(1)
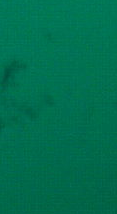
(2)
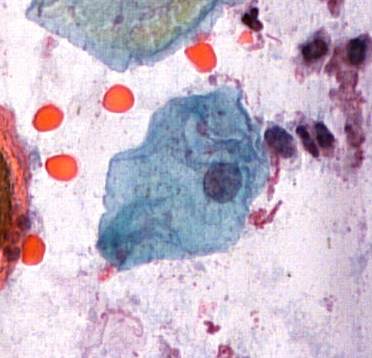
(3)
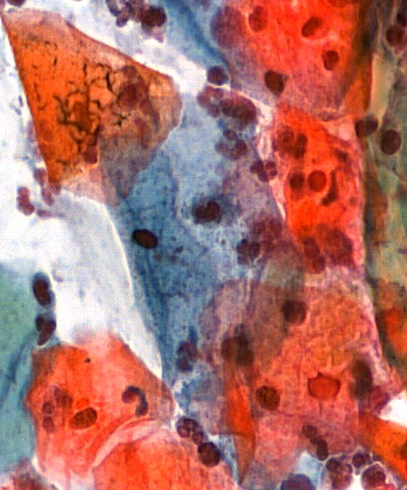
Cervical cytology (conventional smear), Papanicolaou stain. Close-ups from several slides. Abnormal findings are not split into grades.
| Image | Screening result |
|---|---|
| 1 | not suitable for evaluation |
| 2 | negative for intraepithelial lesion or malignancy (NILM) |
| 3 | negative for intraepithelial lesion or malignancy (NILM) |